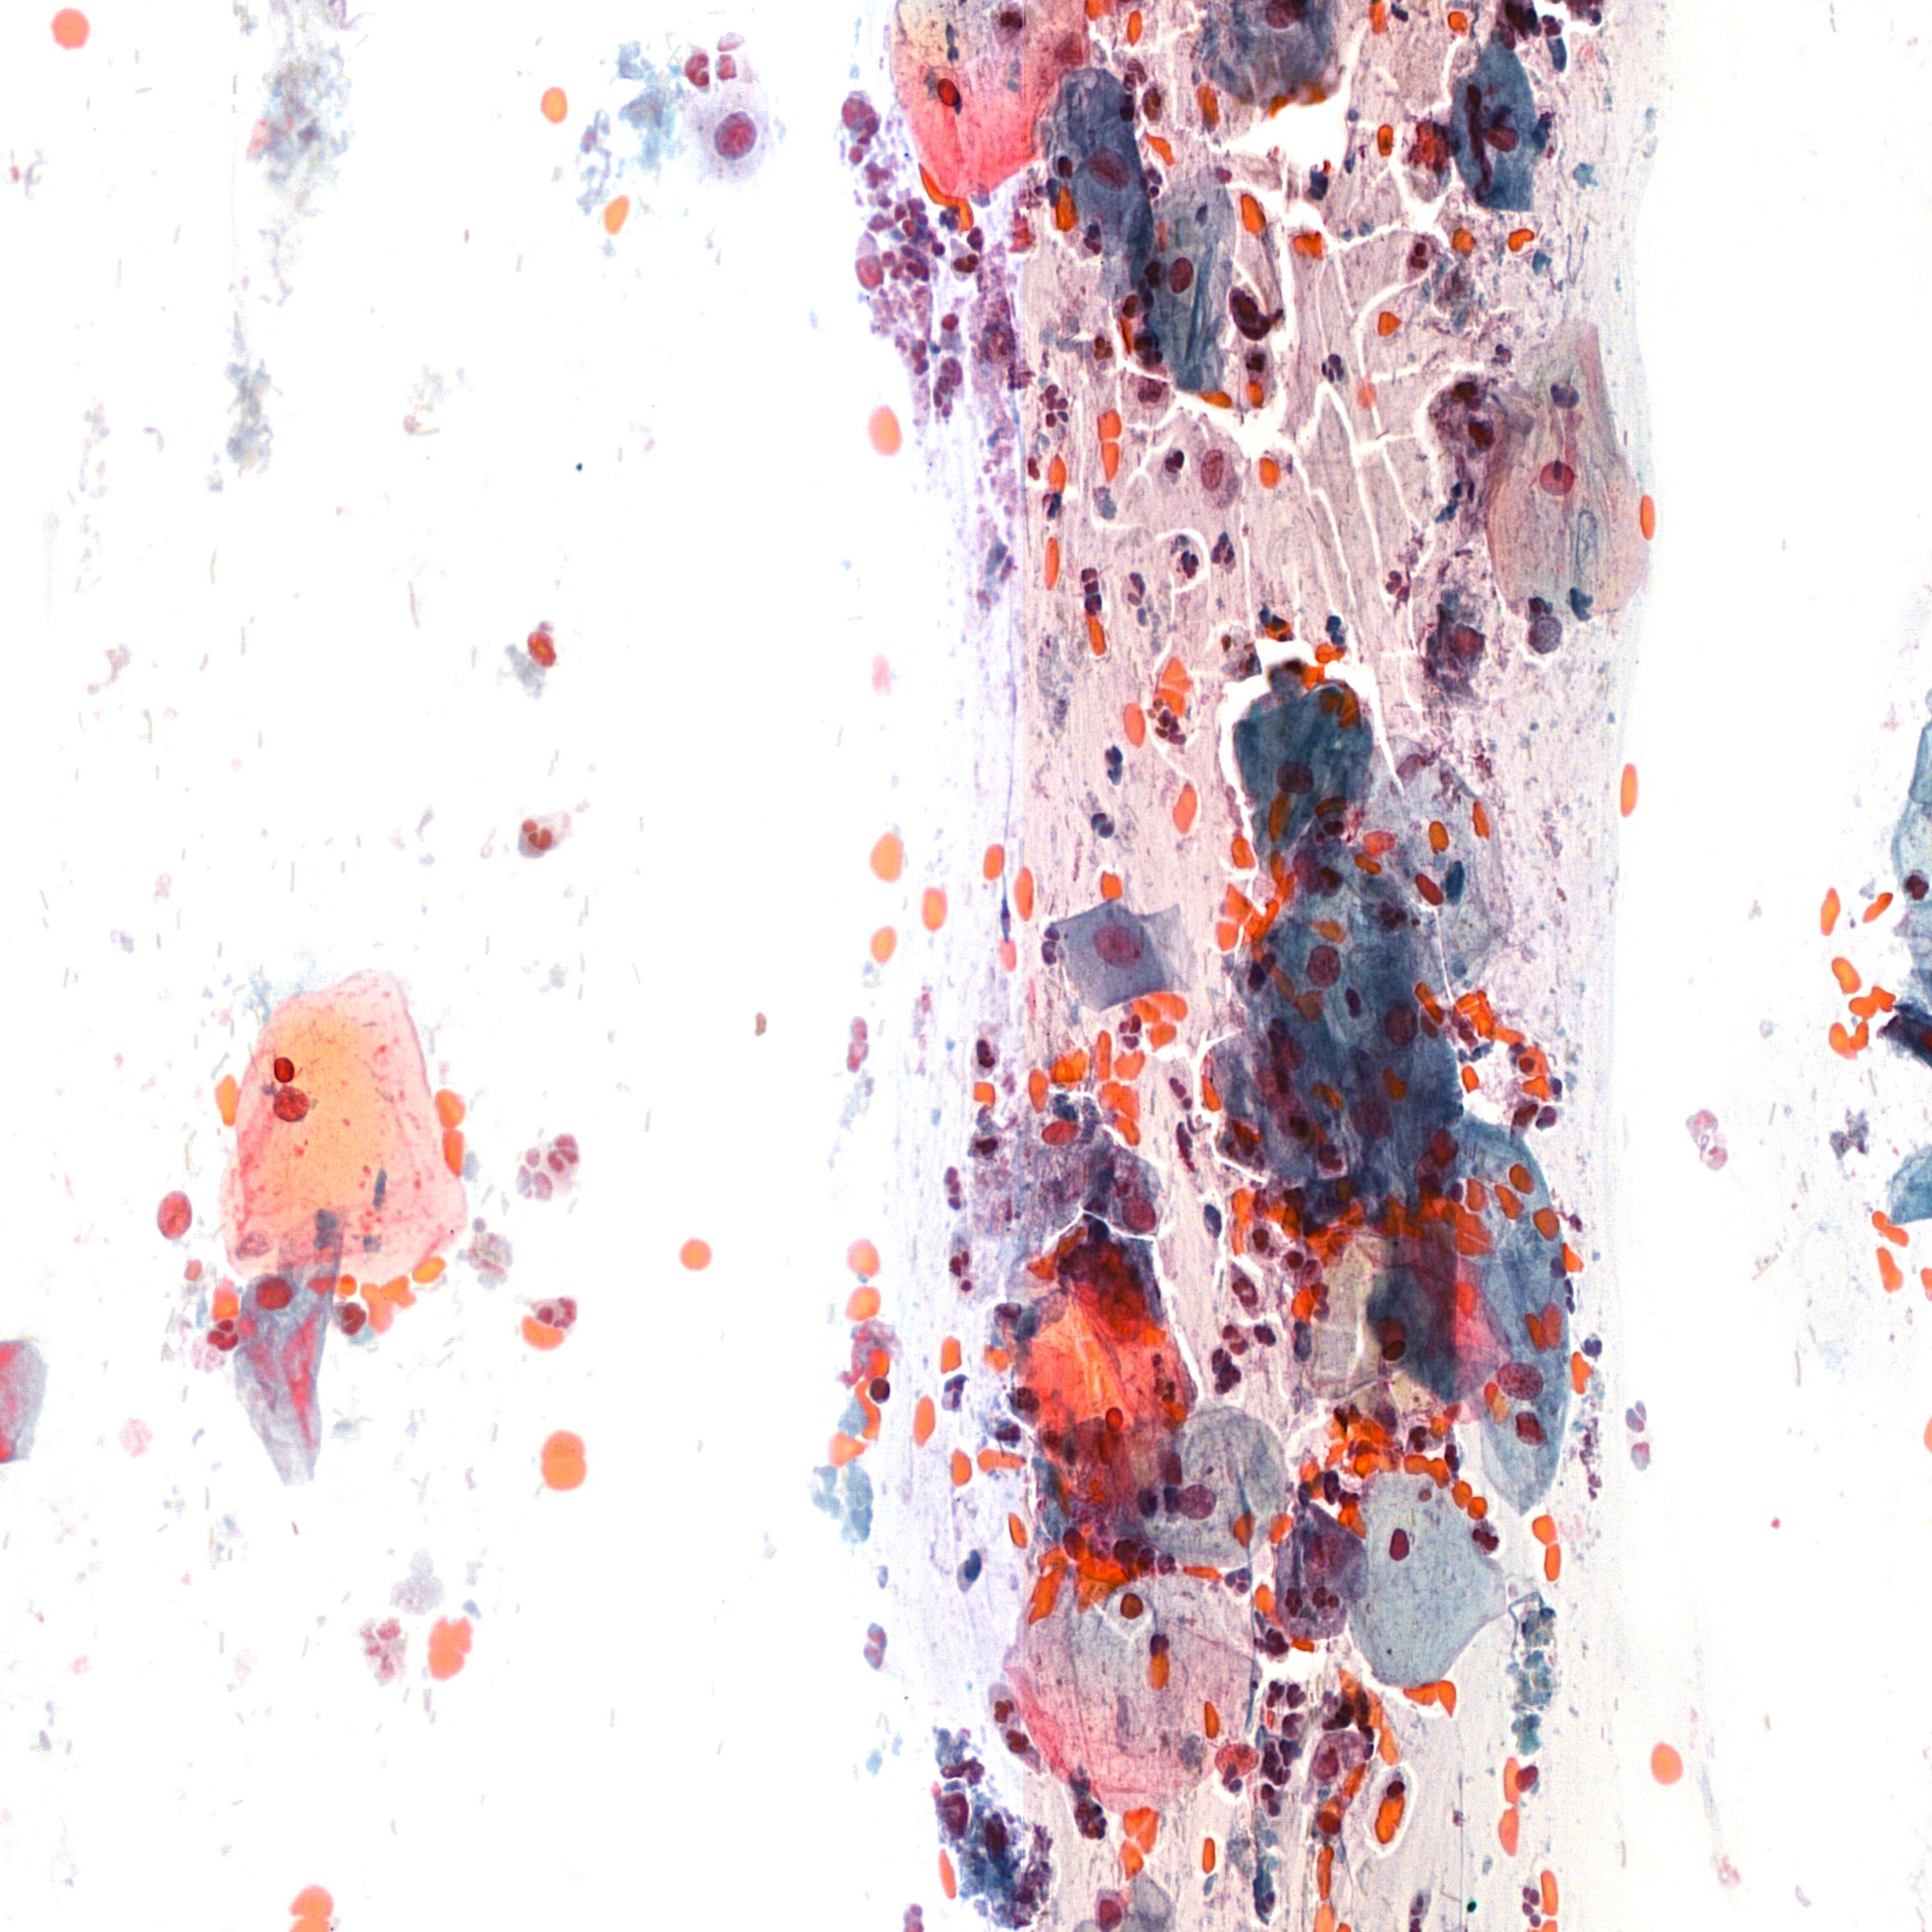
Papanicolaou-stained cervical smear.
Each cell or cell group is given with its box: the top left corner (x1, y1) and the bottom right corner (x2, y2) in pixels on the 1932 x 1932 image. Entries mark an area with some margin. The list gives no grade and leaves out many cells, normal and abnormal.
1. Not interpretable: x1=1115, y1=0, x2=1417, y2=188